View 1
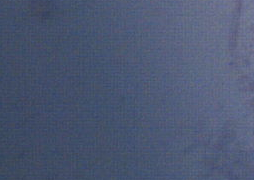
Conventional Pap smear, Papanicolaou stain, scanned with a 20x objective.
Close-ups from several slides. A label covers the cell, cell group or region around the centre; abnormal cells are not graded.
Interpretation: unsuitable for assessment.
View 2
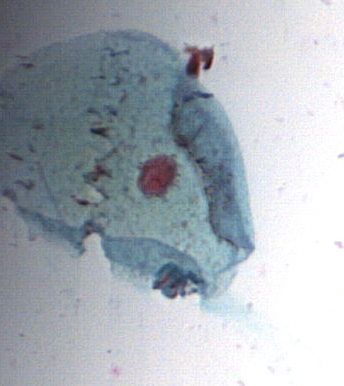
Classified as normal cells (NILM).
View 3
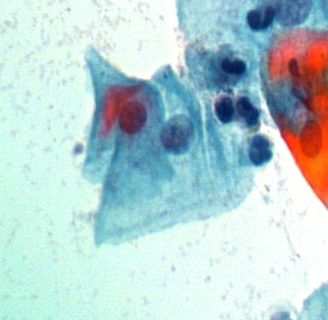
Seen here: normal cells (NILM).
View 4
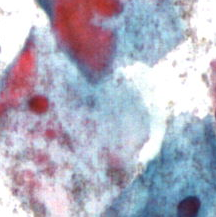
Classified as unsuitable for assessment.
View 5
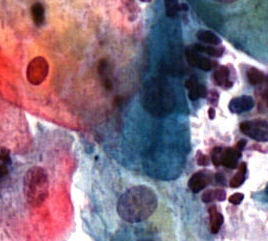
Read as normal cells (NILM).
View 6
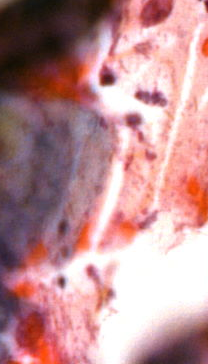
Unsuitable for assessment.
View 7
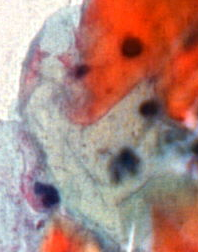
Interpretation: normal cells (NILM).
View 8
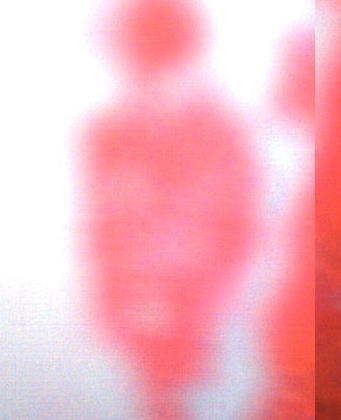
Seen here: unsuitable for assessment.